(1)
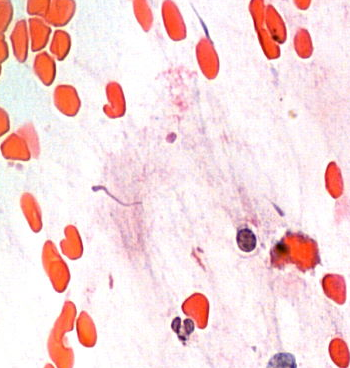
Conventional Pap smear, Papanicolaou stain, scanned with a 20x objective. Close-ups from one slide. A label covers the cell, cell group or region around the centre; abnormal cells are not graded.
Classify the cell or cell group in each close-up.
Seen here: not suitable for evaluation.
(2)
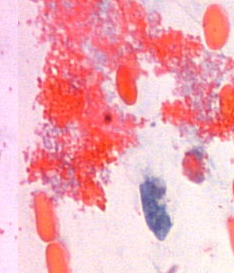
Interpretation: not suitable for evaluation.
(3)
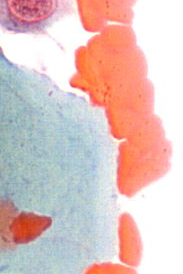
Classified as not suitable for evaluation.
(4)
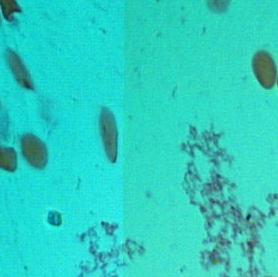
Classified as not suitable for evaluation.
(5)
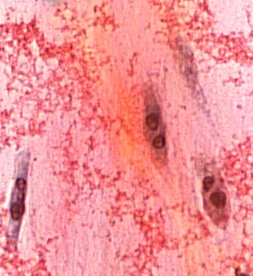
Classified as not suitable for evaluation.